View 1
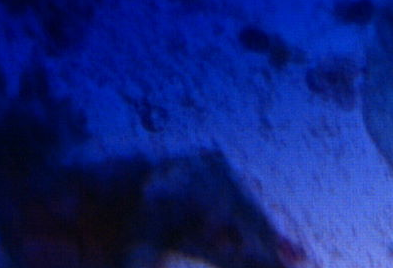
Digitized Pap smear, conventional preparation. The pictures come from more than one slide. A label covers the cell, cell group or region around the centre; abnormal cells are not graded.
Not interpretable.
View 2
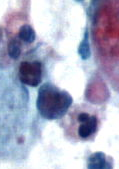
Seen here: not interpretable.
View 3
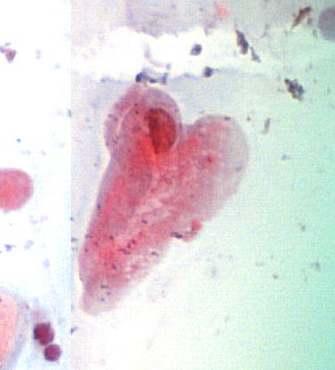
Interpretation: no epithelial abnormality (NILM).
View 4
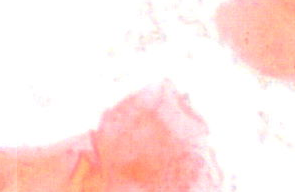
Not interpretable.
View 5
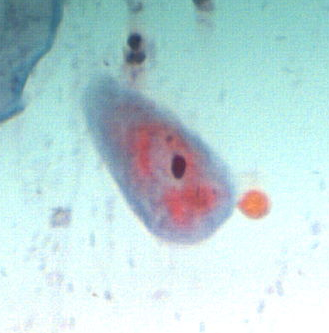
Interpretation: no epithelial abnormality (NILM).